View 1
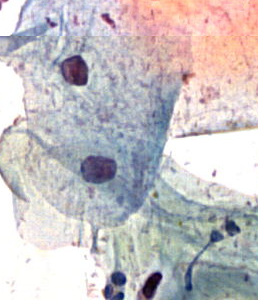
Digitized Pap smear, conventional preparation.
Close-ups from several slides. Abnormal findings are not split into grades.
Normal cells (NILM).
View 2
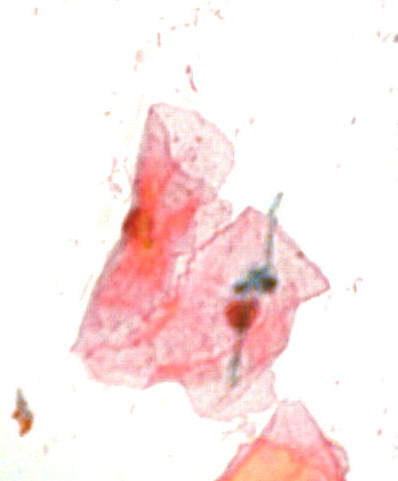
Classified as unsuitable for assessment.
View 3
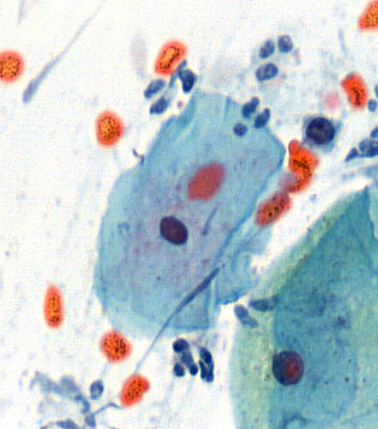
Normal cells (NILM).
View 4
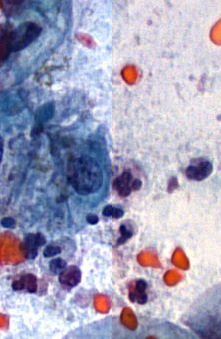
Read as abnormal cells (epithelial cell abnormality).